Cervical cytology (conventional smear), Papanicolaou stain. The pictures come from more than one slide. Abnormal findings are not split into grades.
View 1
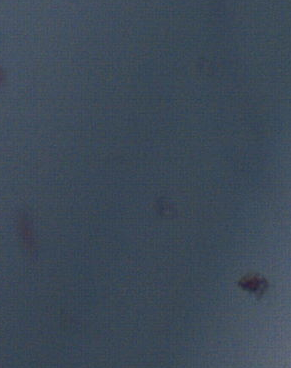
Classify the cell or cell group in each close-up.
Read as unsuitable for assessment.
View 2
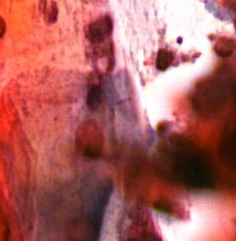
Classified as unsuitable for assessment.
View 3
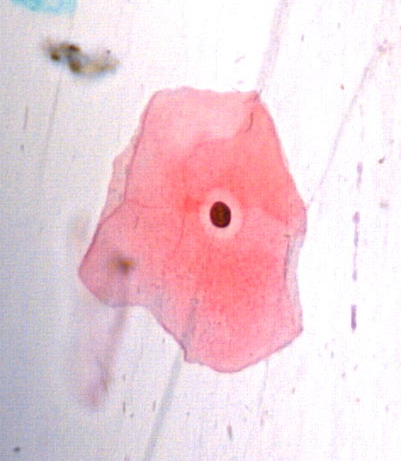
Classified as normal, NILM.
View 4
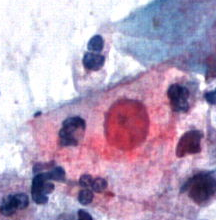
Interpretation: epithelial cell abnormality.
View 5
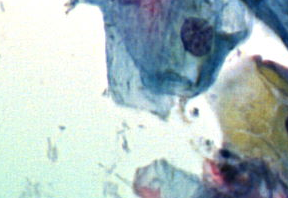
Interpretation: unsuitable for assessment.
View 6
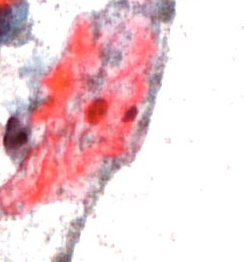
Seen here: normal, NILM.